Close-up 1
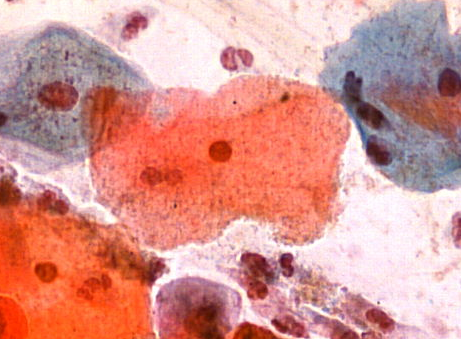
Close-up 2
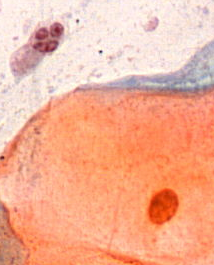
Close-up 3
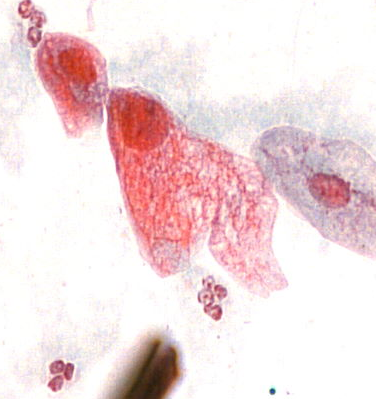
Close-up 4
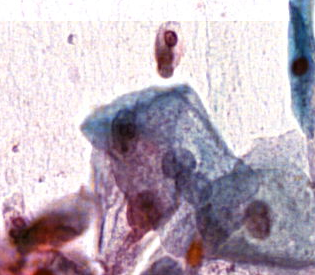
Conventional Pap smear, Papanicolaou stain, scanned with a 20x objective.
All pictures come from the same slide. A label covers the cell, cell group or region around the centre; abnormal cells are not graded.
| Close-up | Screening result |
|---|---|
| 1 | normal, NILM |
| 2 | normal, NILM |
| 3 | abnormal epithelial cells |
| 4 | normal, NILM |